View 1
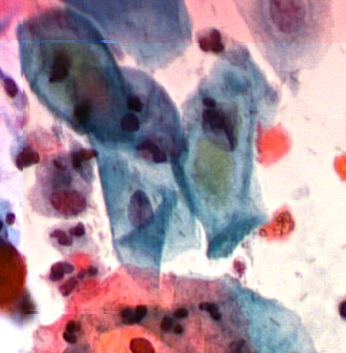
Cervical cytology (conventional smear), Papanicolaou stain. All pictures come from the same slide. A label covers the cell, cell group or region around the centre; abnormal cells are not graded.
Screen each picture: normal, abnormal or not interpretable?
Interpretation: negative for intraepithelial lesion or malignancy (NILM).
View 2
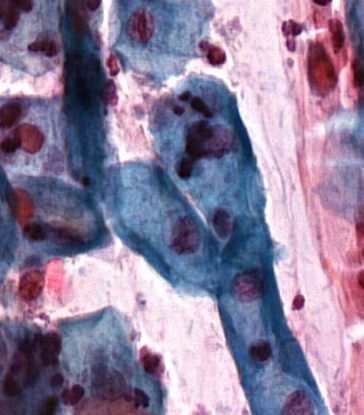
Classified as negative for intraepithelial lesion or malignancy (NILM).
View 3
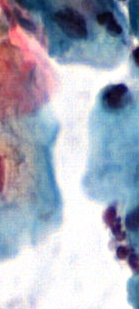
Interpretation: not interpretable.